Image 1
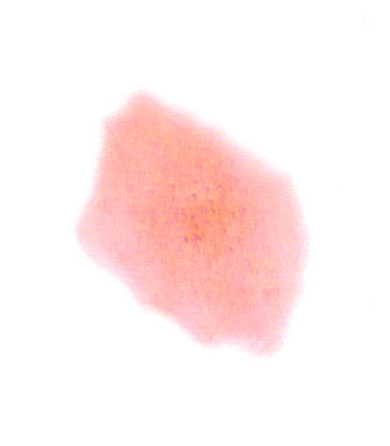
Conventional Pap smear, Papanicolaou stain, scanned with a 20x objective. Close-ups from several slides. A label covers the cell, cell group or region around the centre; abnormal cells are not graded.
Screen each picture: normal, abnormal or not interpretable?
Unsuitable for assessment.
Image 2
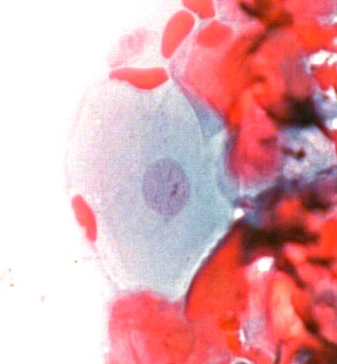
Seen here: normal cells (NILM).